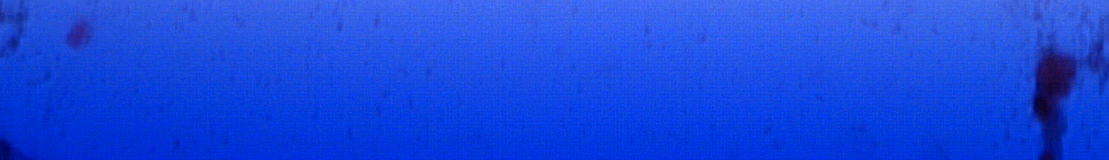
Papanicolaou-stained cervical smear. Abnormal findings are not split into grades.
{"screening_result": "not interpretable"}